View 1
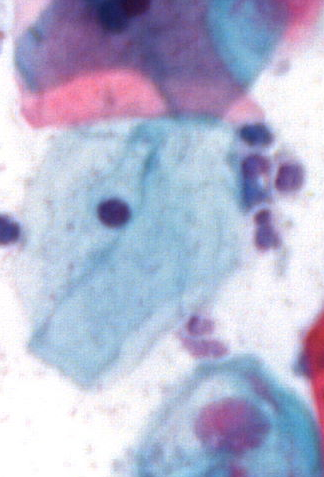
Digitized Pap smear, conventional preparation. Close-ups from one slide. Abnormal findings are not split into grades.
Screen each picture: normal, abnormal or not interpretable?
Classified as abnormal cells (epithelial cell abnormality).
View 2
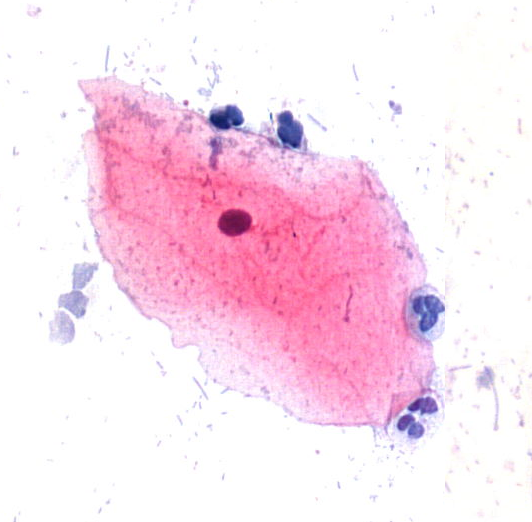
Seen here: normal, NILM.
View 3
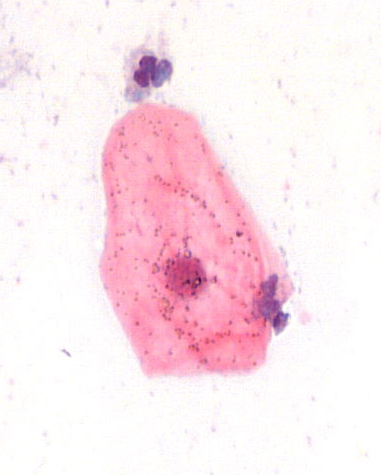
Seen here: normal, NILM.
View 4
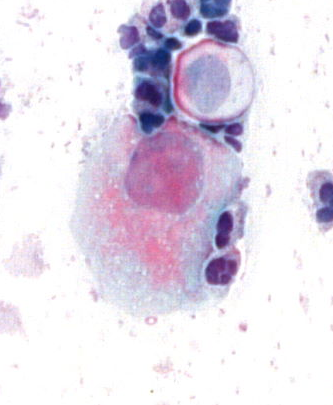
Seen here: abnormal cells (epithelial cell abnormality).
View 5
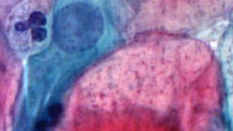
Abnormal cells (epithelial cell abnormality).
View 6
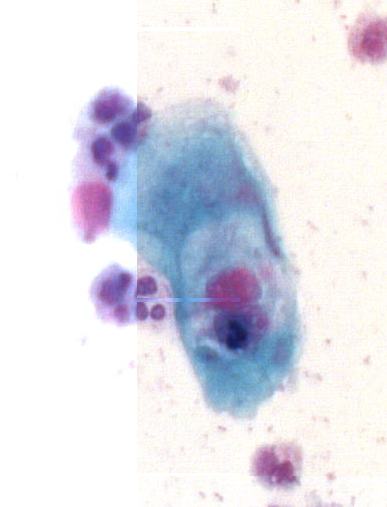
Interpretation: abnormal cells (epithelial cell abnormality).